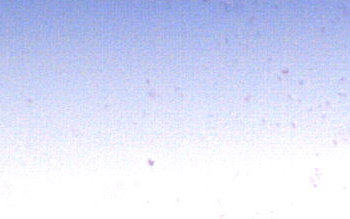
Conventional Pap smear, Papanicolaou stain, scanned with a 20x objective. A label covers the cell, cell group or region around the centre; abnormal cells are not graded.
Interpretation: not suitable for evaluation.